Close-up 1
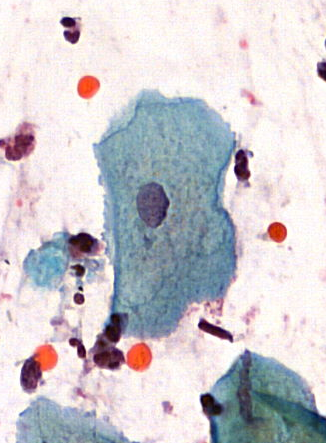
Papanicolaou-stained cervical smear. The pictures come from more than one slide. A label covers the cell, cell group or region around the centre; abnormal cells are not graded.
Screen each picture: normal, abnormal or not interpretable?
Seen here: normal, NILM.
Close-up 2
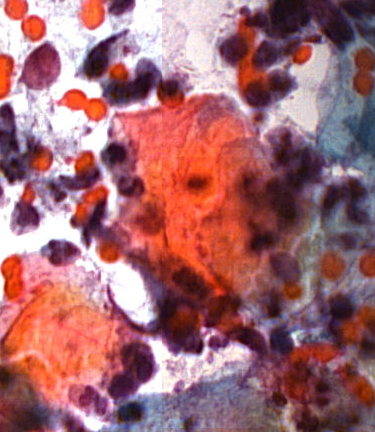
Read as normal, NILM.
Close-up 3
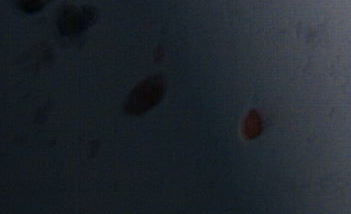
Seen here: not suitable for evaluation.
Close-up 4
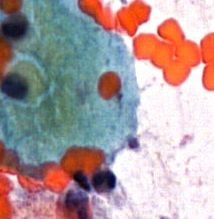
Seen here: normal, NILM.
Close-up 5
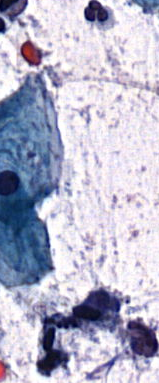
Not suitable for evaluation.